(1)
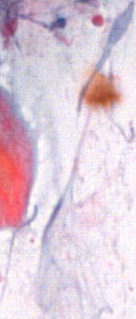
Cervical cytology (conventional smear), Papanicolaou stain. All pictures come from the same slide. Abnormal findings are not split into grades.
Screening result: not interpretable
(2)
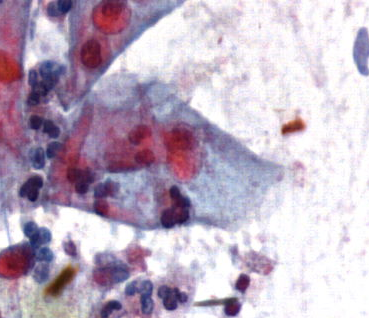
Screening result: epithelial cell abnormality
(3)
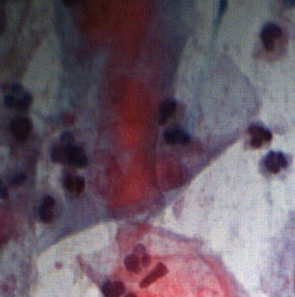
Screening result: not interpretable
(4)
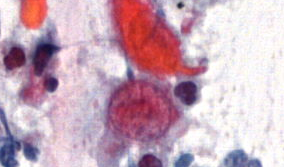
Screening result: not interpretable